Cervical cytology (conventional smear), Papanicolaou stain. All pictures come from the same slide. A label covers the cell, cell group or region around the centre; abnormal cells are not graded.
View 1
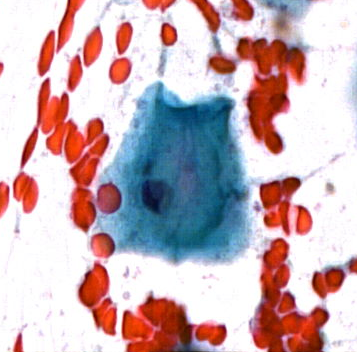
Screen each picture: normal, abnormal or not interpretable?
Interpretation: no epithelial abnormality (NILM).
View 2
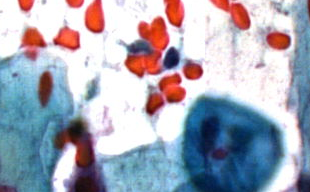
Classified as no epithelial abnormality (NILM).
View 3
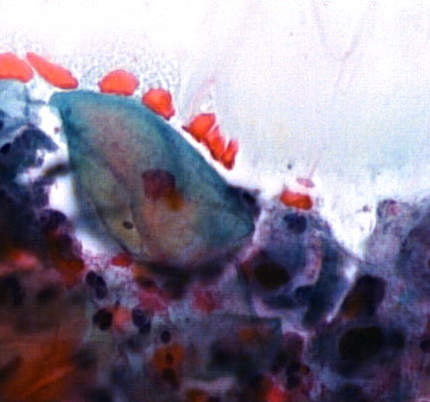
No epithelial abnormality (NILM).
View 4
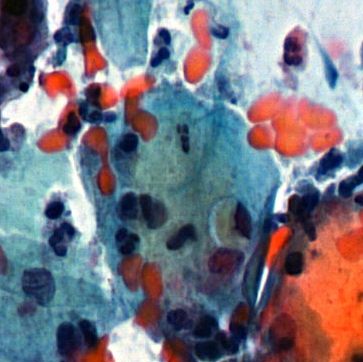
Classified as no epithelial abnormality (NILM).
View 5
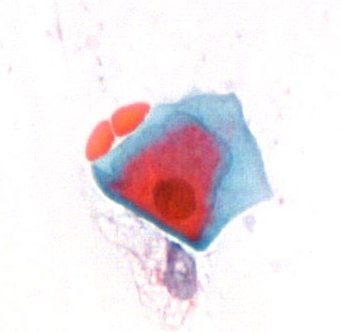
Seen here: no epithelial abnormality (NILM).